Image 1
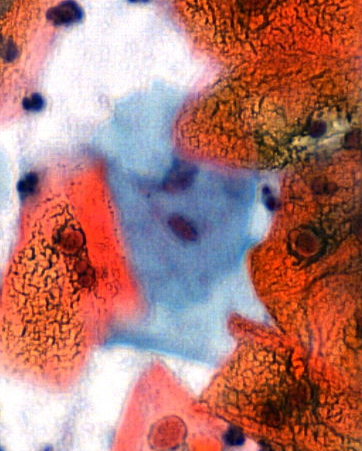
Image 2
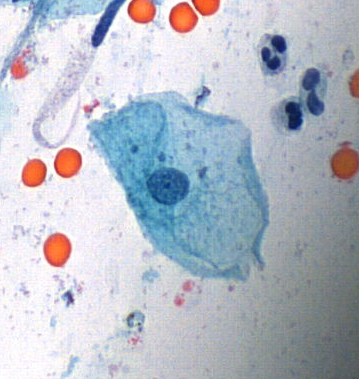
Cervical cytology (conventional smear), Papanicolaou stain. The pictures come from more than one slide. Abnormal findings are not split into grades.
Image 1: not suitable for evaluation
Image 2: normal cells (NILM)